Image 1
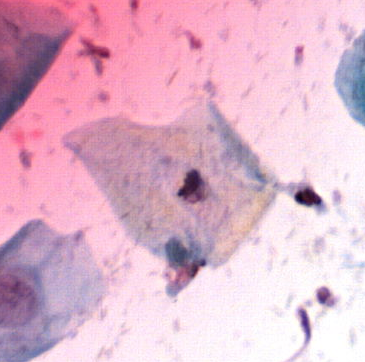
Digitized Pap smear, conventional preparation.
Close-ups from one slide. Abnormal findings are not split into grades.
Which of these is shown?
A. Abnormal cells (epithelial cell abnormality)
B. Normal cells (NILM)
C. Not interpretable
B. Normal cells (NILM)
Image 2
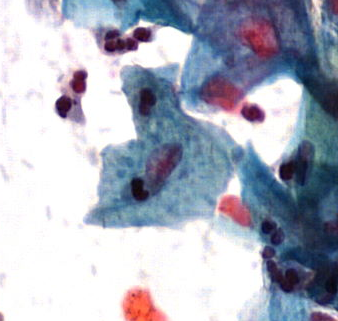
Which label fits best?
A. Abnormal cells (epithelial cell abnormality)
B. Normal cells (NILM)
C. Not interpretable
A. Abnormal cells (epithelial cell abnormality)